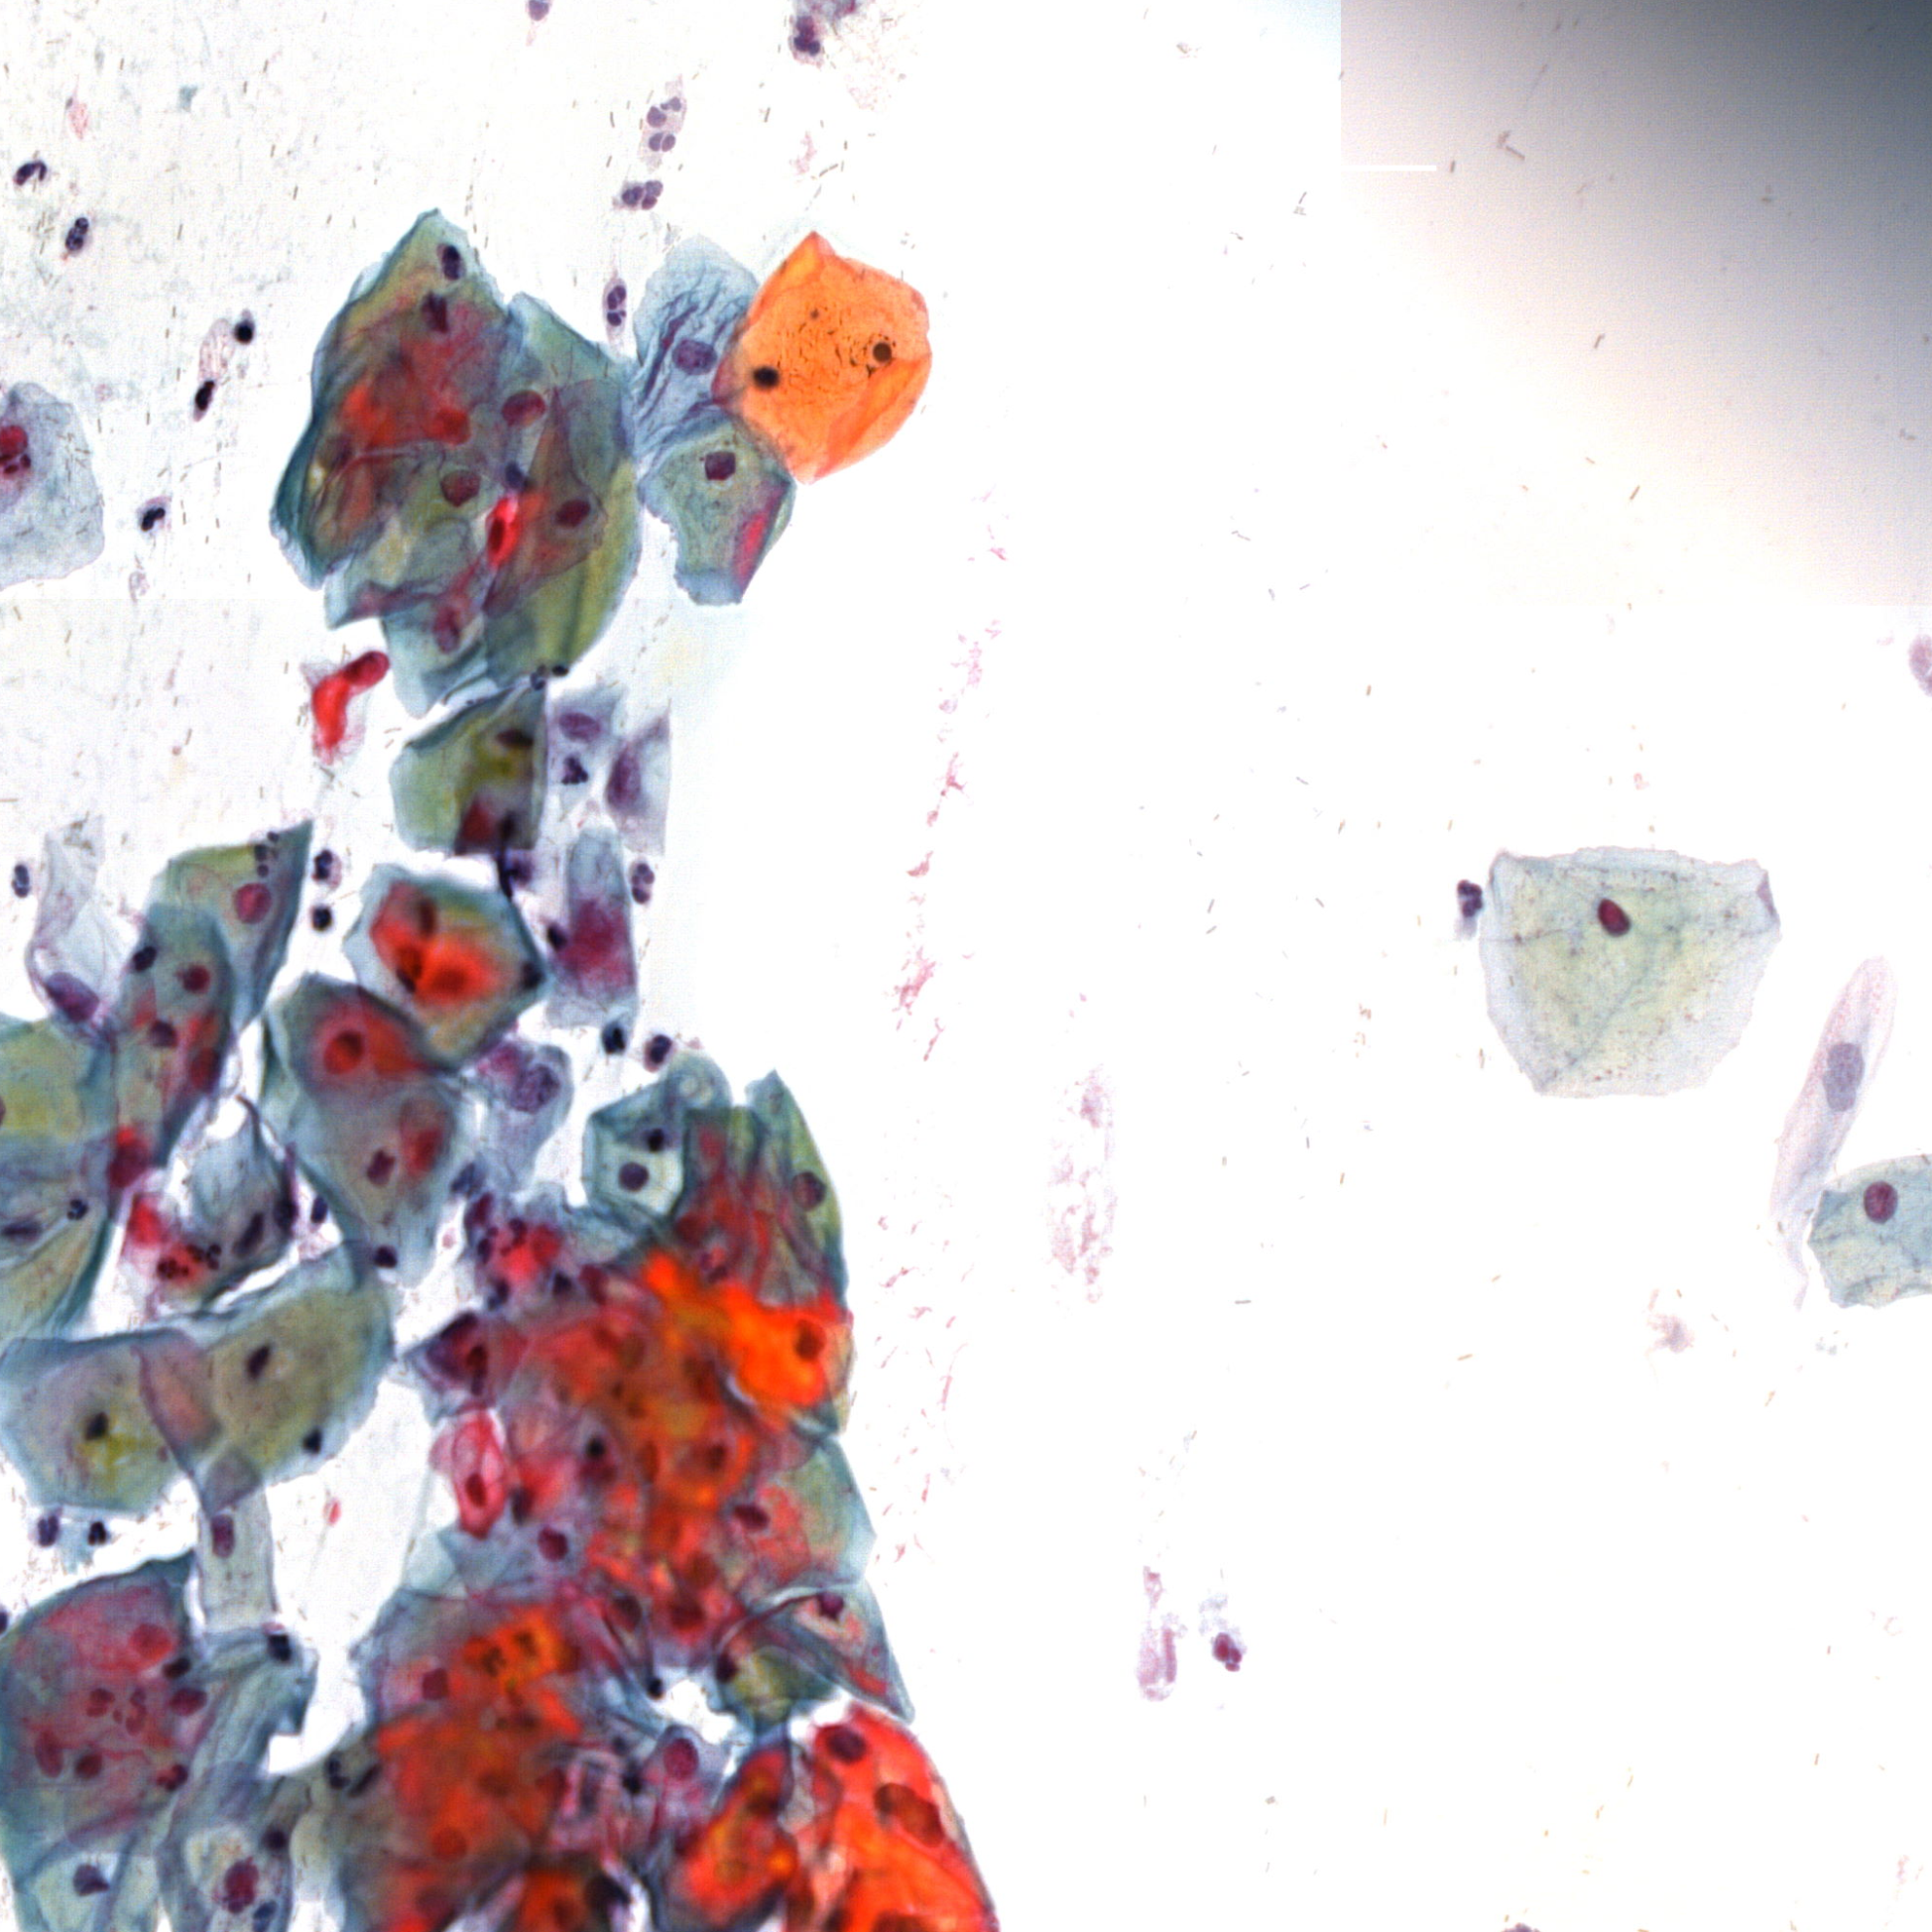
Conventional Pap smear, Papanicolaou stain, scanned with a 20x objective.
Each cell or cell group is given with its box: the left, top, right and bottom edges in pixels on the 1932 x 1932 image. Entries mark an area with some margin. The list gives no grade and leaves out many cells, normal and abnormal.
Not suitable for evaluation at left=0, top=301, right=186, bottom=679
Not suitable for evaluation at left=321, top=983, right=544, bottom=1260
Not suitable for evaluation at left=399, top=1780, right=666, bottom=1932